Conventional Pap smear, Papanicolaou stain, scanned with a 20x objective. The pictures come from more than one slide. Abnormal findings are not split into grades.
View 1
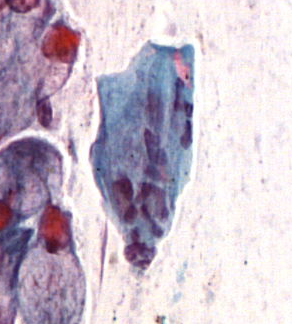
{"screening_result": "normal cells (NILM)"}
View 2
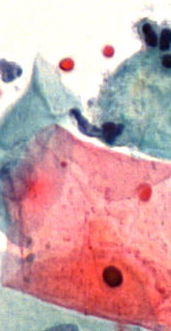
{"screening_result": "normal cells (NILM)"}
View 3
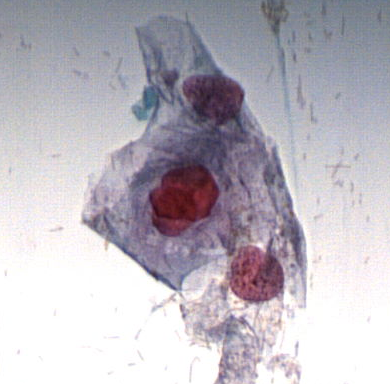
{"screening_result": "abnormal cells (epithelial cell abnormality)"}